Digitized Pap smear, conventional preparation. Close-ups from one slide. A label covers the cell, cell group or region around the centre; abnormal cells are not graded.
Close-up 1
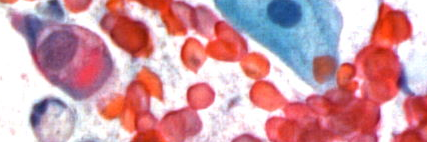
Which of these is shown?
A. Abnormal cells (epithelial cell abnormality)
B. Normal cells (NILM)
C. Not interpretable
B. Normal cells (NILM)
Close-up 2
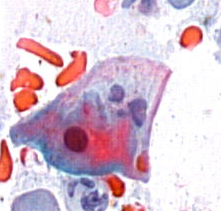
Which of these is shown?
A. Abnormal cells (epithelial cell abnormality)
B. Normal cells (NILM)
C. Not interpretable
B. Normal cells (NILM)